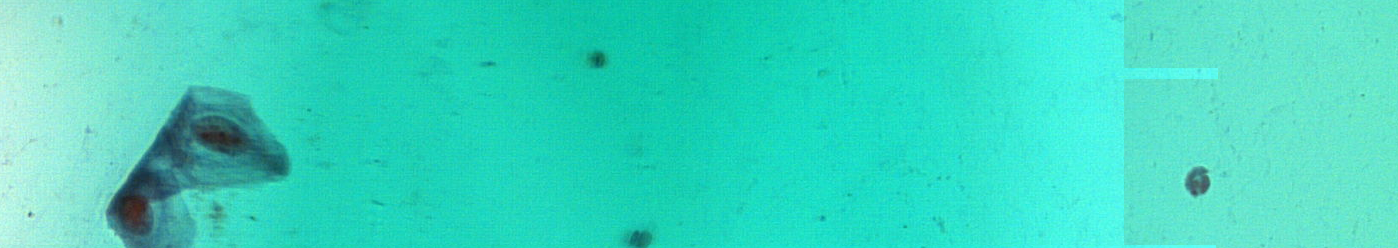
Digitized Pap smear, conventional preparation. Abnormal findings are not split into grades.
Classified as abnormal epithelial cells.